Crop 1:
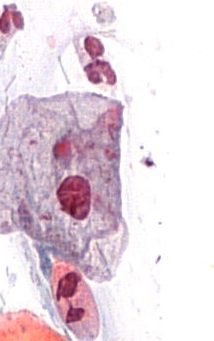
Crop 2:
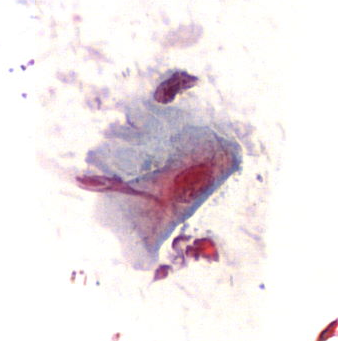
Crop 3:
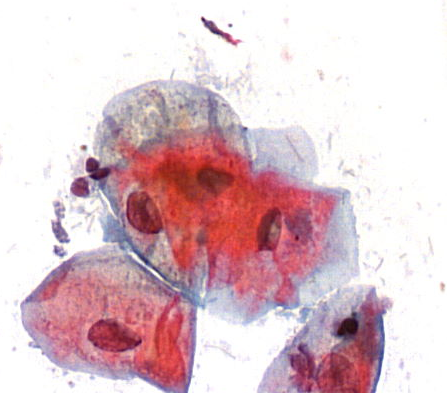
Conventional Pap smear, Papanicolaou stain, scanned with a 20x objective.
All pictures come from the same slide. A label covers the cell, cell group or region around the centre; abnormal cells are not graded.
Crop 1: negative for intraepithelial lesion or malignancy (NILM)
Crop 2: negative for intraepithelial lesion or malignancy (NILM)
Crop 3: abnormal epithelial cells